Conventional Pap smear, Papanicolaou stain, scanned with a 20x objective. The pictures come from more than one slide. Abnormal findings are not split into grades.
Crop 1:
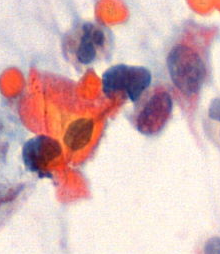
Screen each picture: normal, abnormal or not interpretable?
Read as abnormal cells (epithelial cell abnormality).
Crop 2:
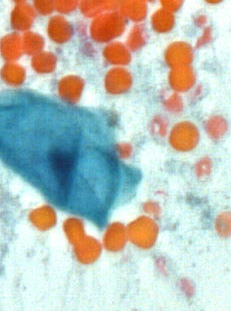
Classified as normal, NILM.
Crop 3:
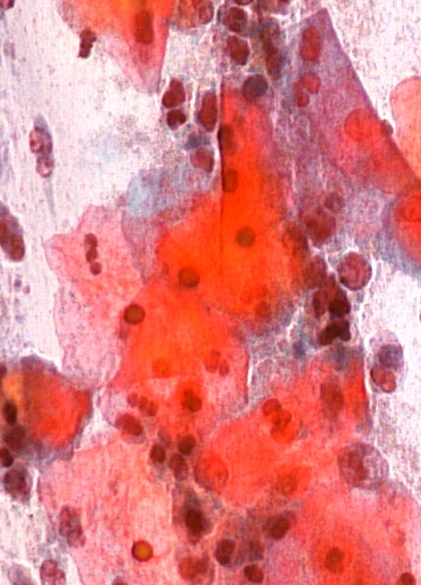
Interpretation: normal, NILM.
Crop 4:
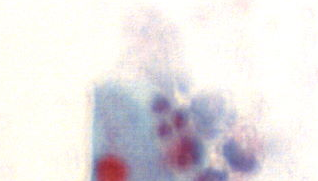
Interpretation: not suitable for evaluation.
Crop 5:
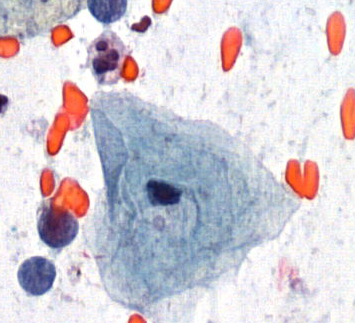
Interpretation: normal, NILM.